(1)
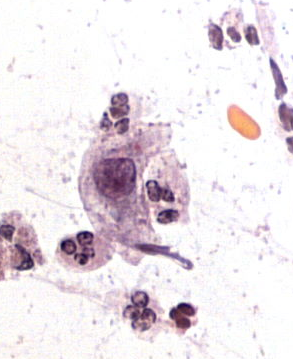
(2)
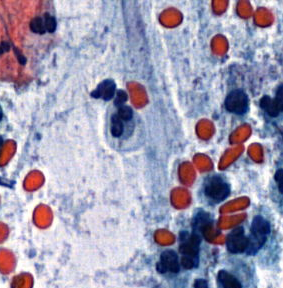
Papanicolaou-stained cervical smear.
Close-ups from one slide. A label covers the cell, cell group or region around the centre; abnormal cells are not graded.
Image 1: epithelial cell abnormality
Image 2: not suitable for evaluation